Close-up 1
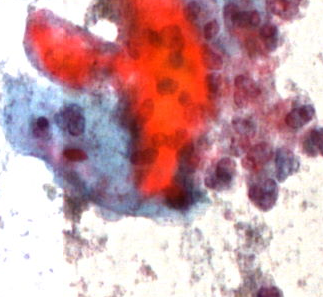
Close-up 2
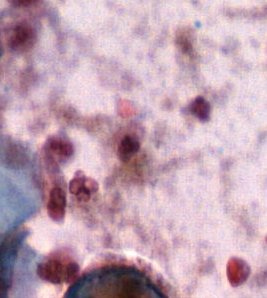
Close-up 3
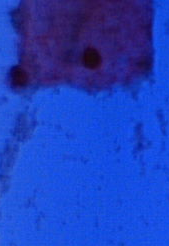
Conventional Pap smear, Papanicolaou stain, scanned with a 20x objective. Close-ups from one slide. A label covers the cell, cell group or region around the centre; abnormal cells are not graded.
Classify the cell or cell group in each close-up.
Close-up 1: normal, NILM
Close-up 2: not interpretable
Close-up 3: not interpretable